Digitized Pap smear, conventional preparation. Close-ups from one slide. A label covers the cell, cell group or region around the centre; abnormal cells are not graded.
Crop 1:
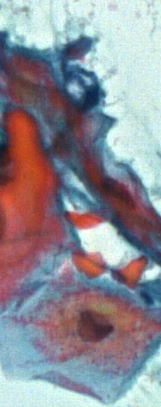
{"screening_result": "normal cells (NILM)"}
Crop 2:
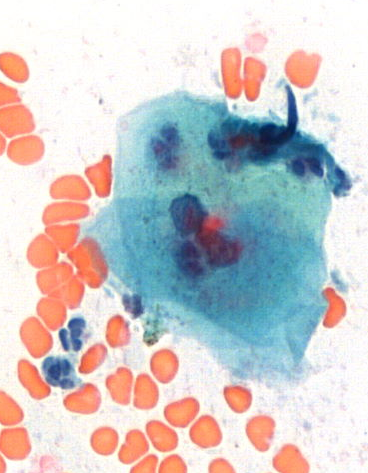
{"screening_result": "normal cells (NILM)"}
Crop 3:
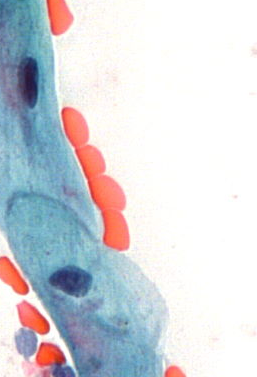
{"screening_result": "abnormal cells (epithelial cell abnormality)"}
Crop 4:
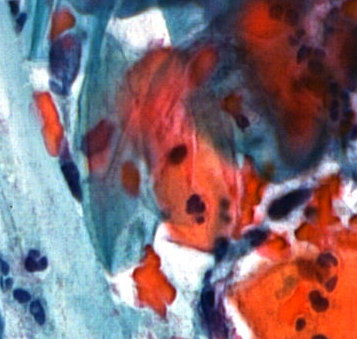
{"screening_result": "normal cells (NILM)"}